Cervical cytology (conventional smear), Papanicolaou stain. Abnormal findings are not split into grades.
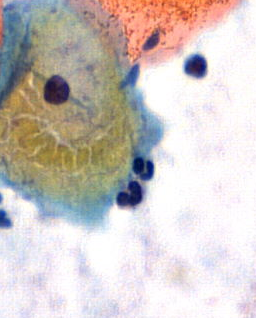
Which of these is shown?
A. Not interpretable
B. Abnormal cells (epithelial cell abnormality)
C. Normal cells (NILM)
A. Not interpretable